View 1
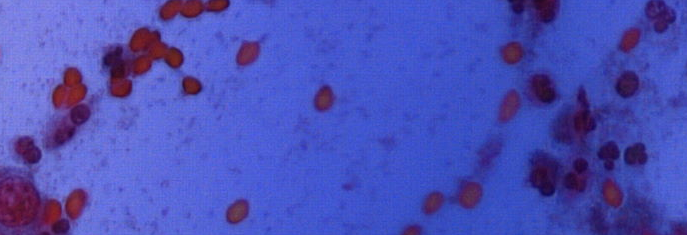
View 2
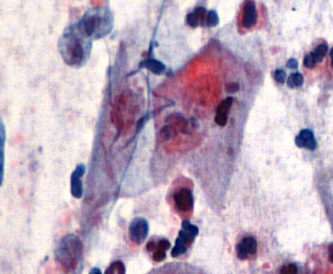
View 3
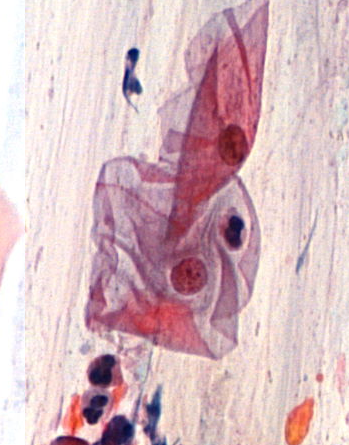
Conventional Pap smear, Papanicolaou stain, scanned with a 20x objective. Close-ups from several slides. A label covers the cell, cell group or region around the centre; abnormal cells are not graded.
View 1: not suitable for evaluation
View 2: abnormal cells (epithelial cell abnormality)
View 3: normal cells (NILM)